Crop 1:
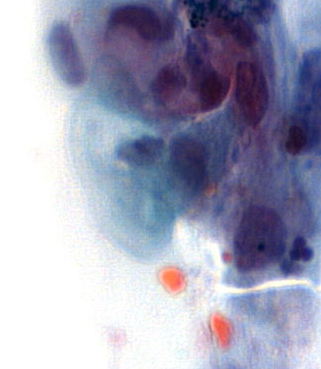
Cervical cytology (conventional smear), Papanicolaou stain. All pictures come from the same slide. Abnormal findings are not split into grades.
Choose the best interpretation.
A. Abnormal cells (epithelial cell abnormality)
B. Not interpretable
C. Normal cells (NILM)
A. Abnormal cells (epithelial cell abnormality)
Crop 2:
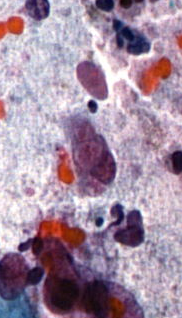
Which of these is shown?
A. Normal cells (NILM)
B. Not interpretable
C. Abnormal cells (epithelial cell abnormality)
A. Normal cells (NILM)
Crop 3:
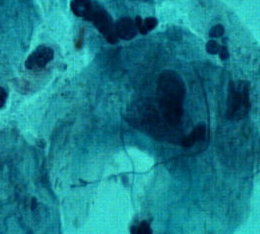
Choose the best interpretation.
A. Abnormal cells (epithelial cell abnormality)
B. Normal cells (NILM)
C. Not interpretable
A. Abnormal cells (epithelial cell abnormality)